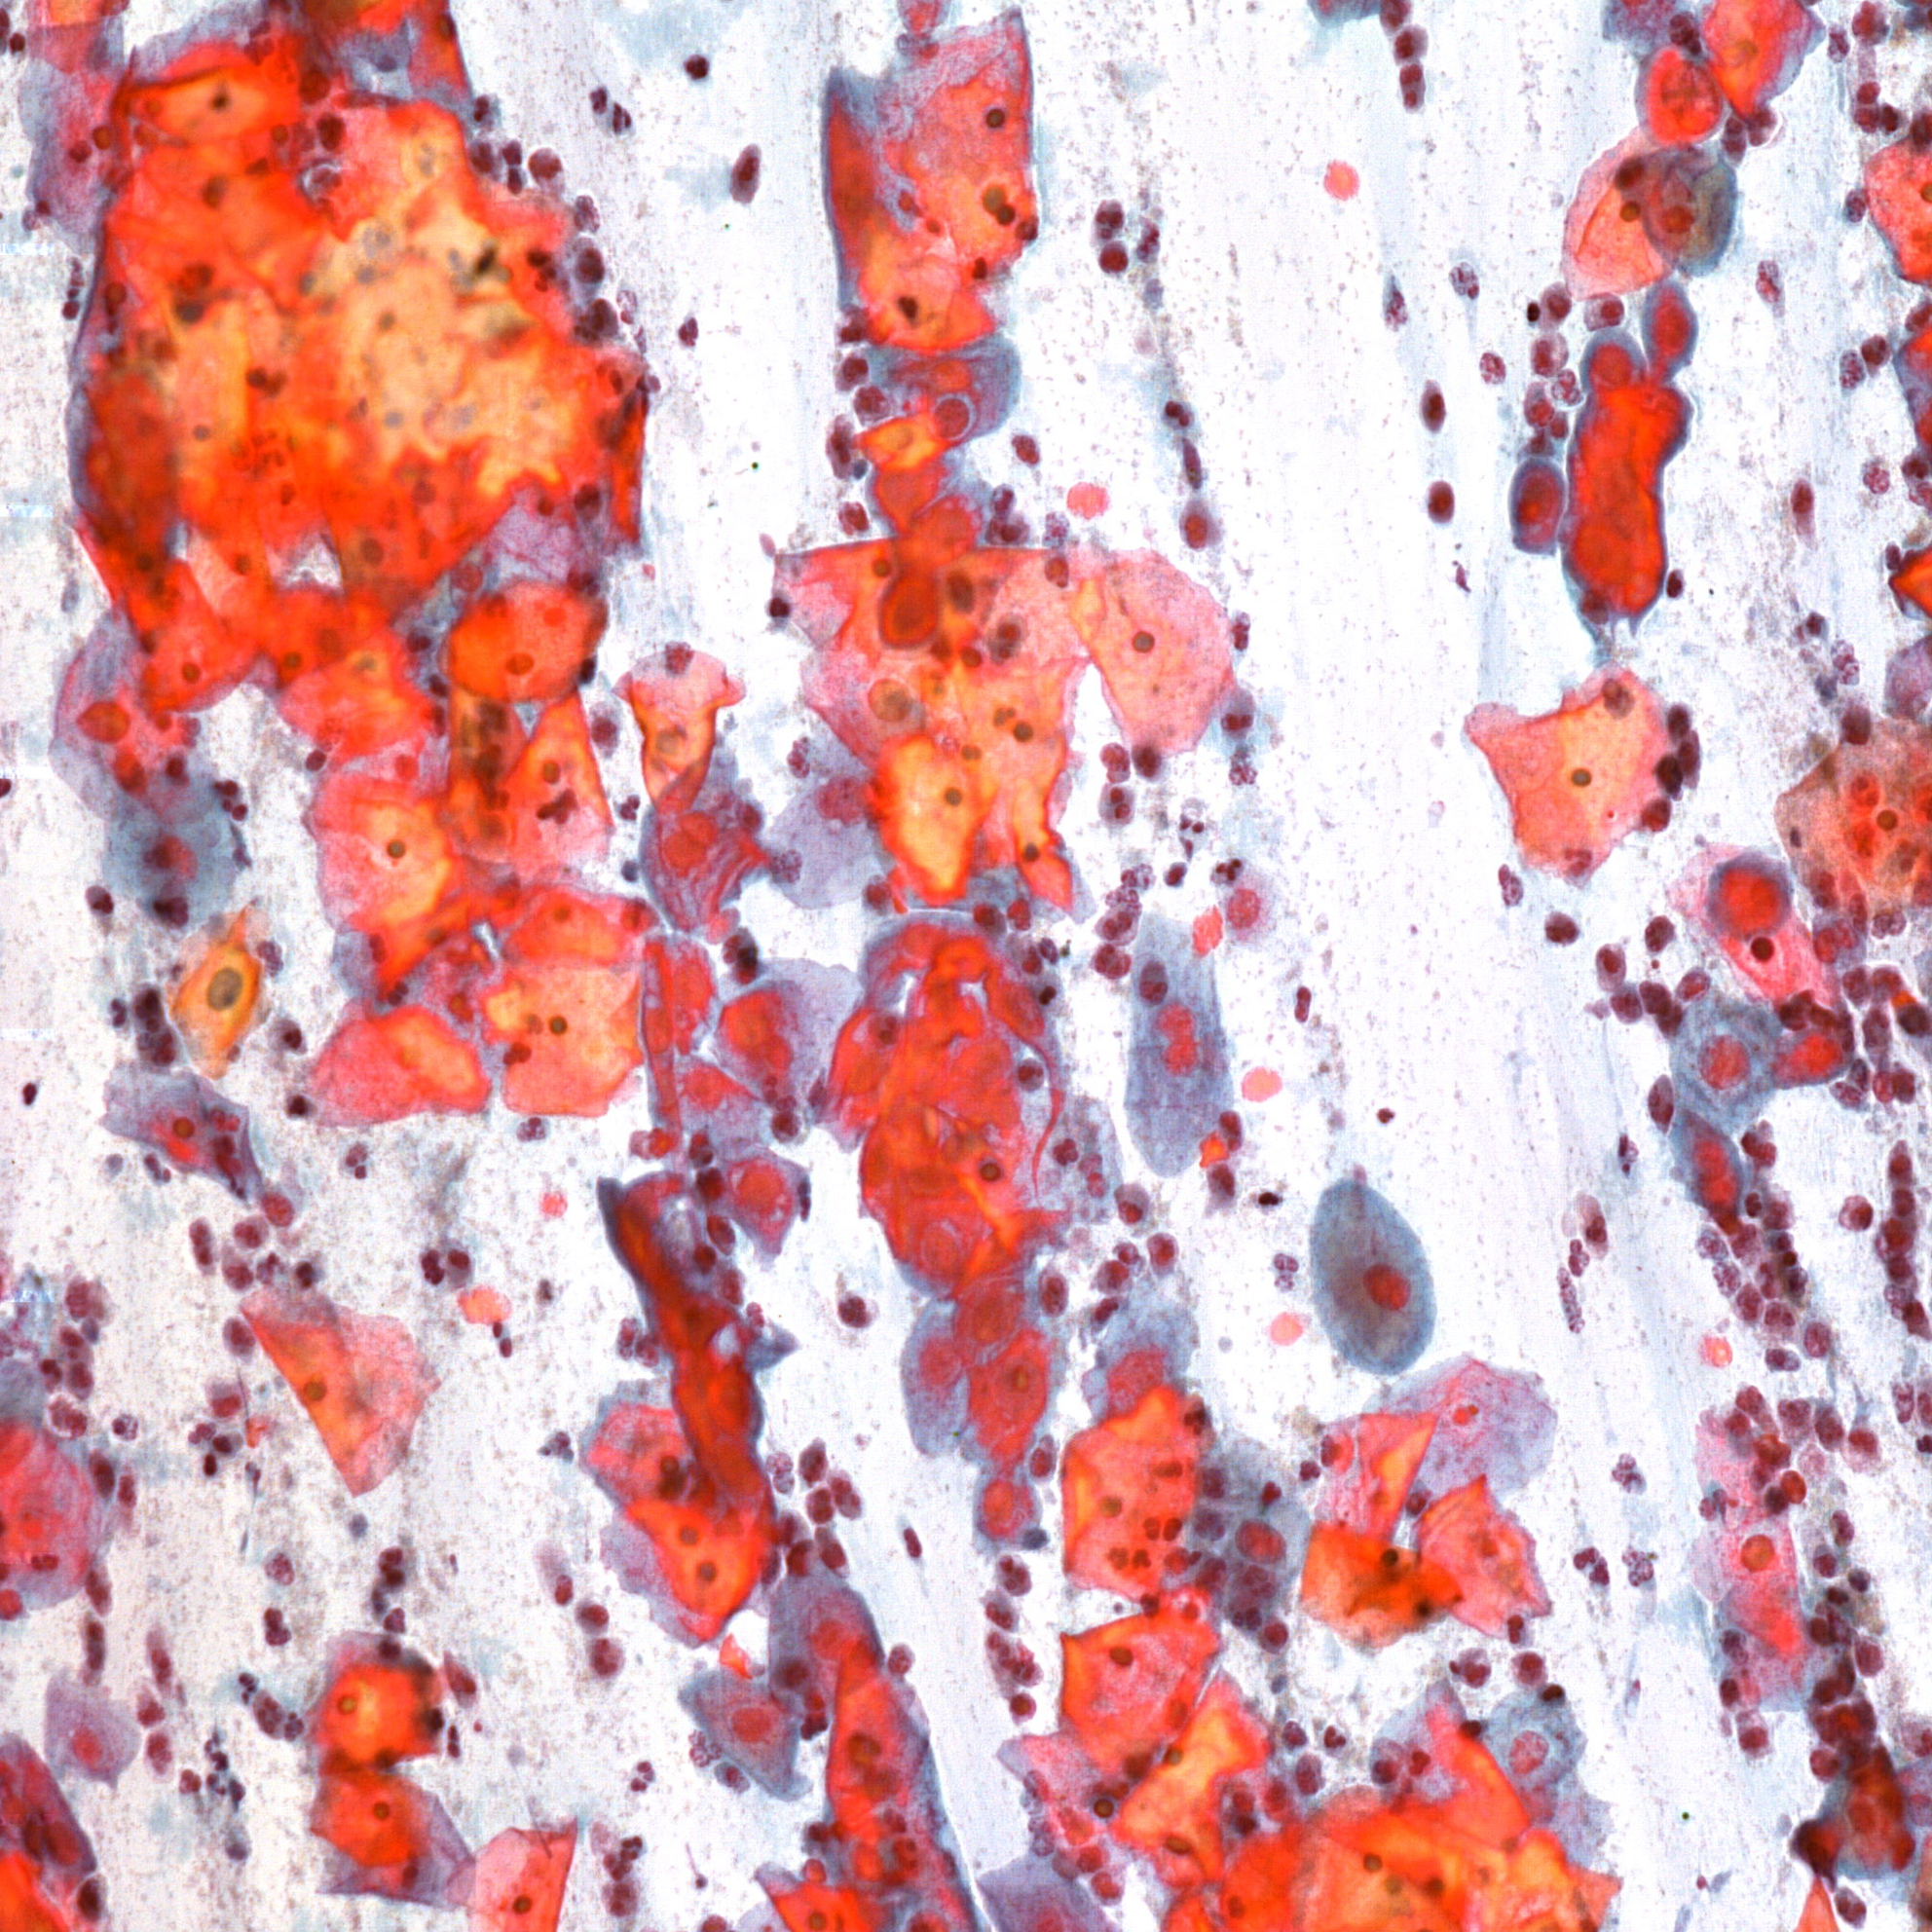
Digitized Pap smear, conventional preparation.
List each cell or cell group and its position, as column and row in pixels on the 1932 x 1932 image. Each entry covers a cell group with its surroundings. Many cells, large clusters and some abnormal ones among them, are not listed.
Negative for intraepithelial lesion or malignancy (NILM): column 1624, row 223; column 1597, row 778; column 1859, row 783; column 1370, row 1269; column 362, row 1402; column 1769, row 1563; column 372, row 1760; column 1884, row 1818